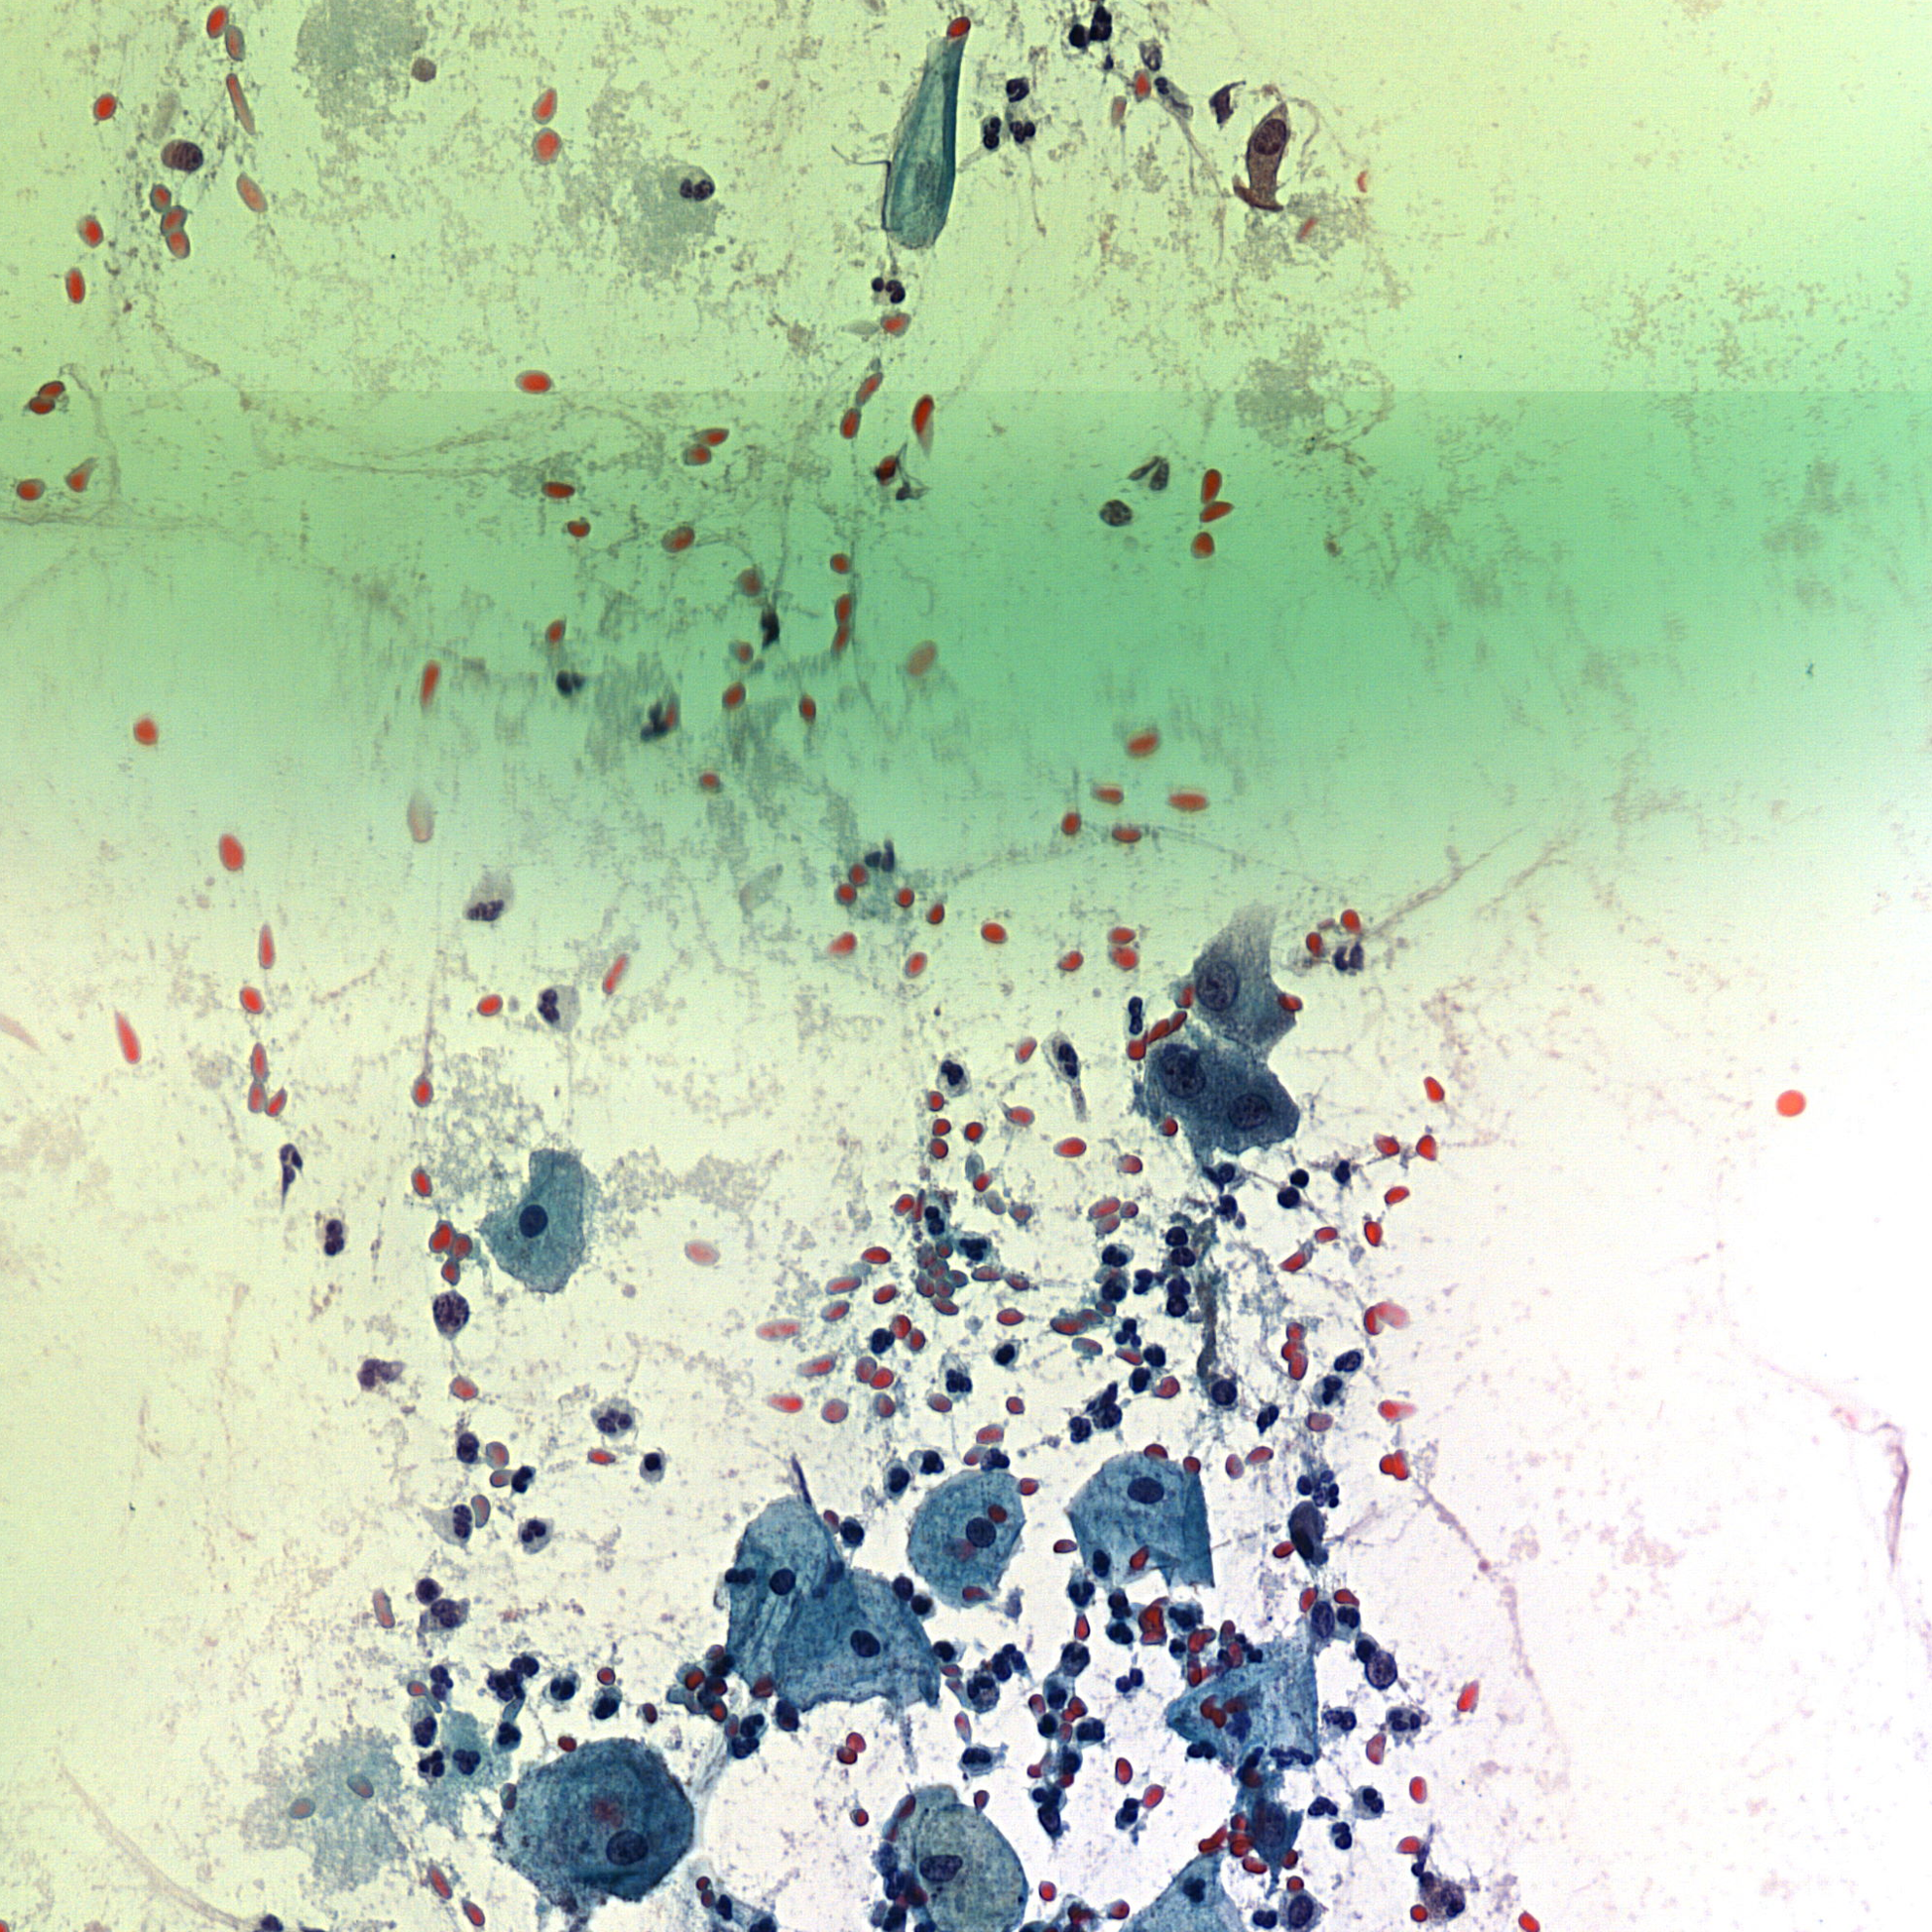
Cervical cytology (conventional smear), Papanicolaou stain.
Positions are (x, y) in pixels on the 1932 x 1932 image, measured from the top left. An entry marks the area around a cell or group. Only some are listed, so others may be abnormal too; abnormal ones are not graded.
Negative for intraepithelial lesion or malignancy (NILM): (535, 1227); (1142, 1514); (969, 1533); (831, 1604); (1250, 1702); (597, 1820); (950, 1865)
Unsuitable for assessment: (1189, 1907)